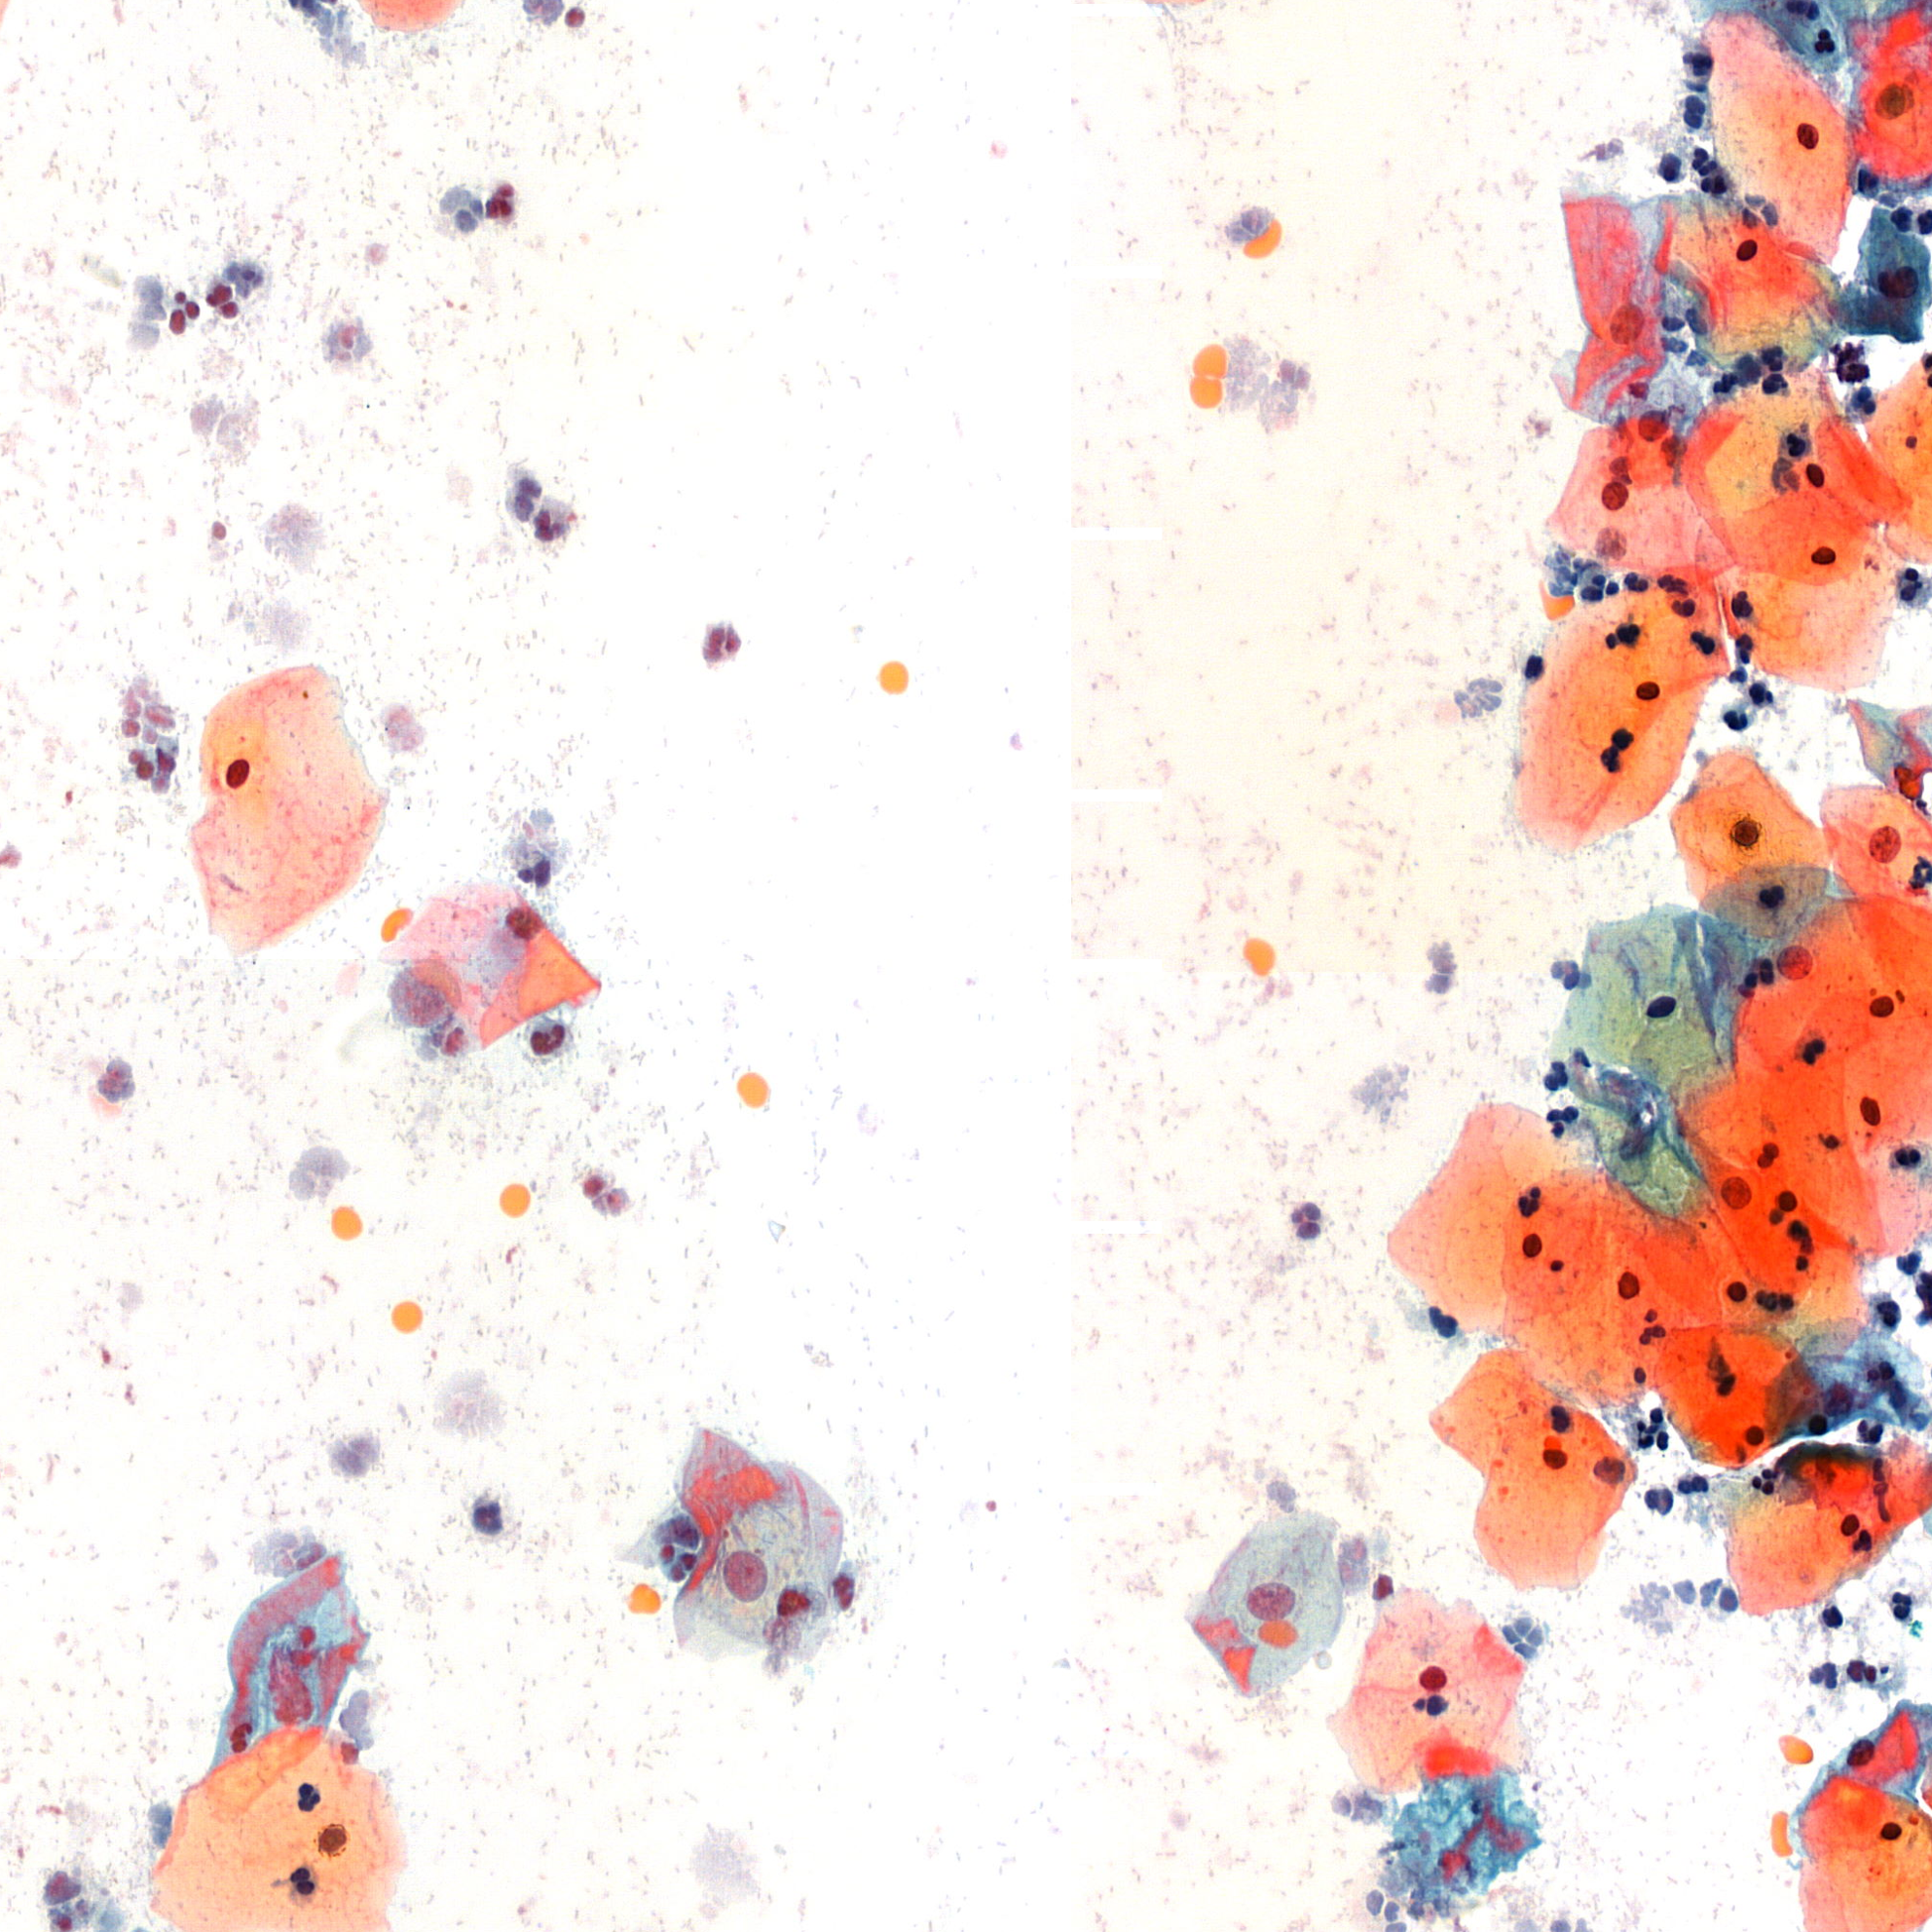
Conventional Pap smear, Papanicolaou stain, scanned with a 20x objective.
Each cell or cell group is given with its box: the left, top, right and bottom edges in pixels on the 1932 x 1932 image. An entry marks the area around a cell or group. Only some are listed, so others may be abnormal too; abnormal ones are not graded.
1. Abnormal epithelial cells: left=1625, top=0, right=1867, bottom=103
2. Abnormal epithelial cells: left=141, top=1462, right=454, bottom=1818